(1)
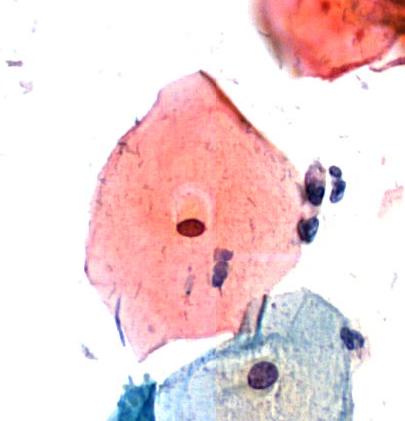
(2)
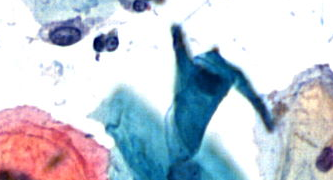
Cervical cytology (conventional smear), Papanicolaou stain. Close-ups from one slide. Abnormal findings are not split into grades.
Image 1: negative for intraepithelial lesion or malignancy (NILM)
Image 2: negative for intraepithelial lesion or malignancy (NILM)